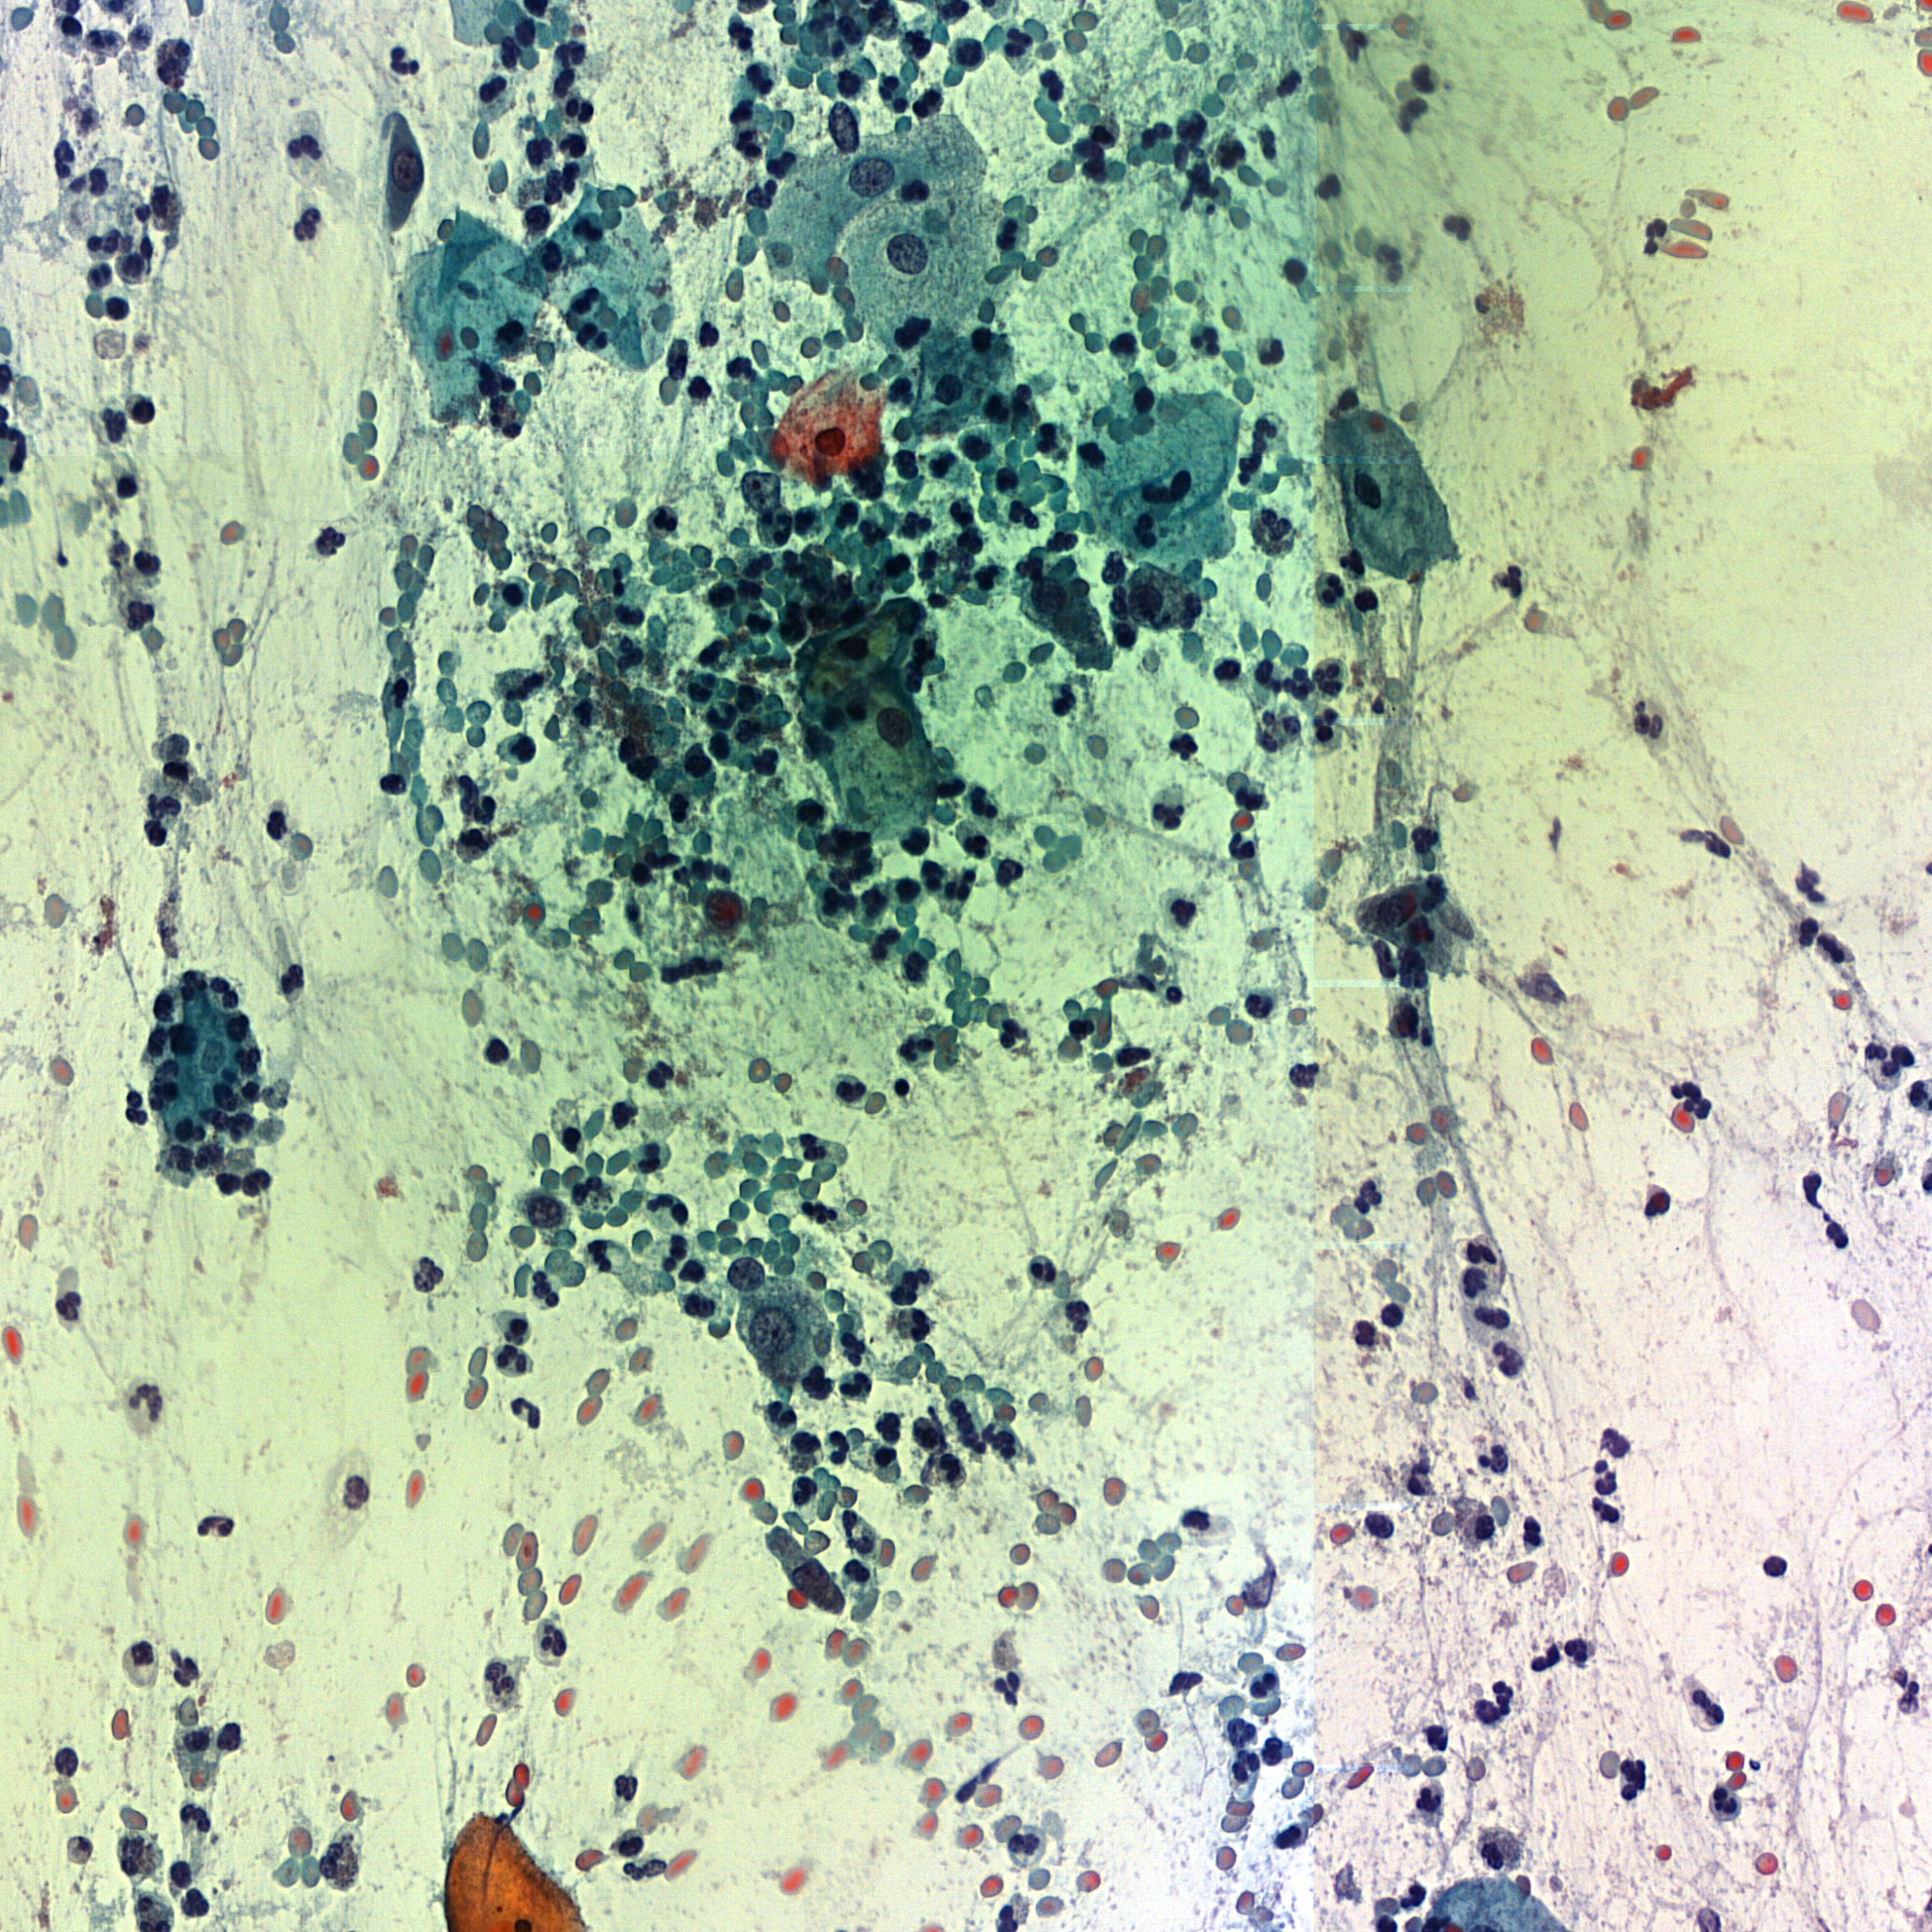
Conventional Pap smear, Papanicolaou stain, scanned with a 20x objective.
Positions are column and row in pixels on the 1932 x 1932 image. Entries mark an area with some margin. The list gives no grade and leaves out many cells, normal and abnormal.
No epithelial abnormality (NILM): column 1383, row 495; column 1159, row 504
Unsuitable for assessment: column 203, row 1070